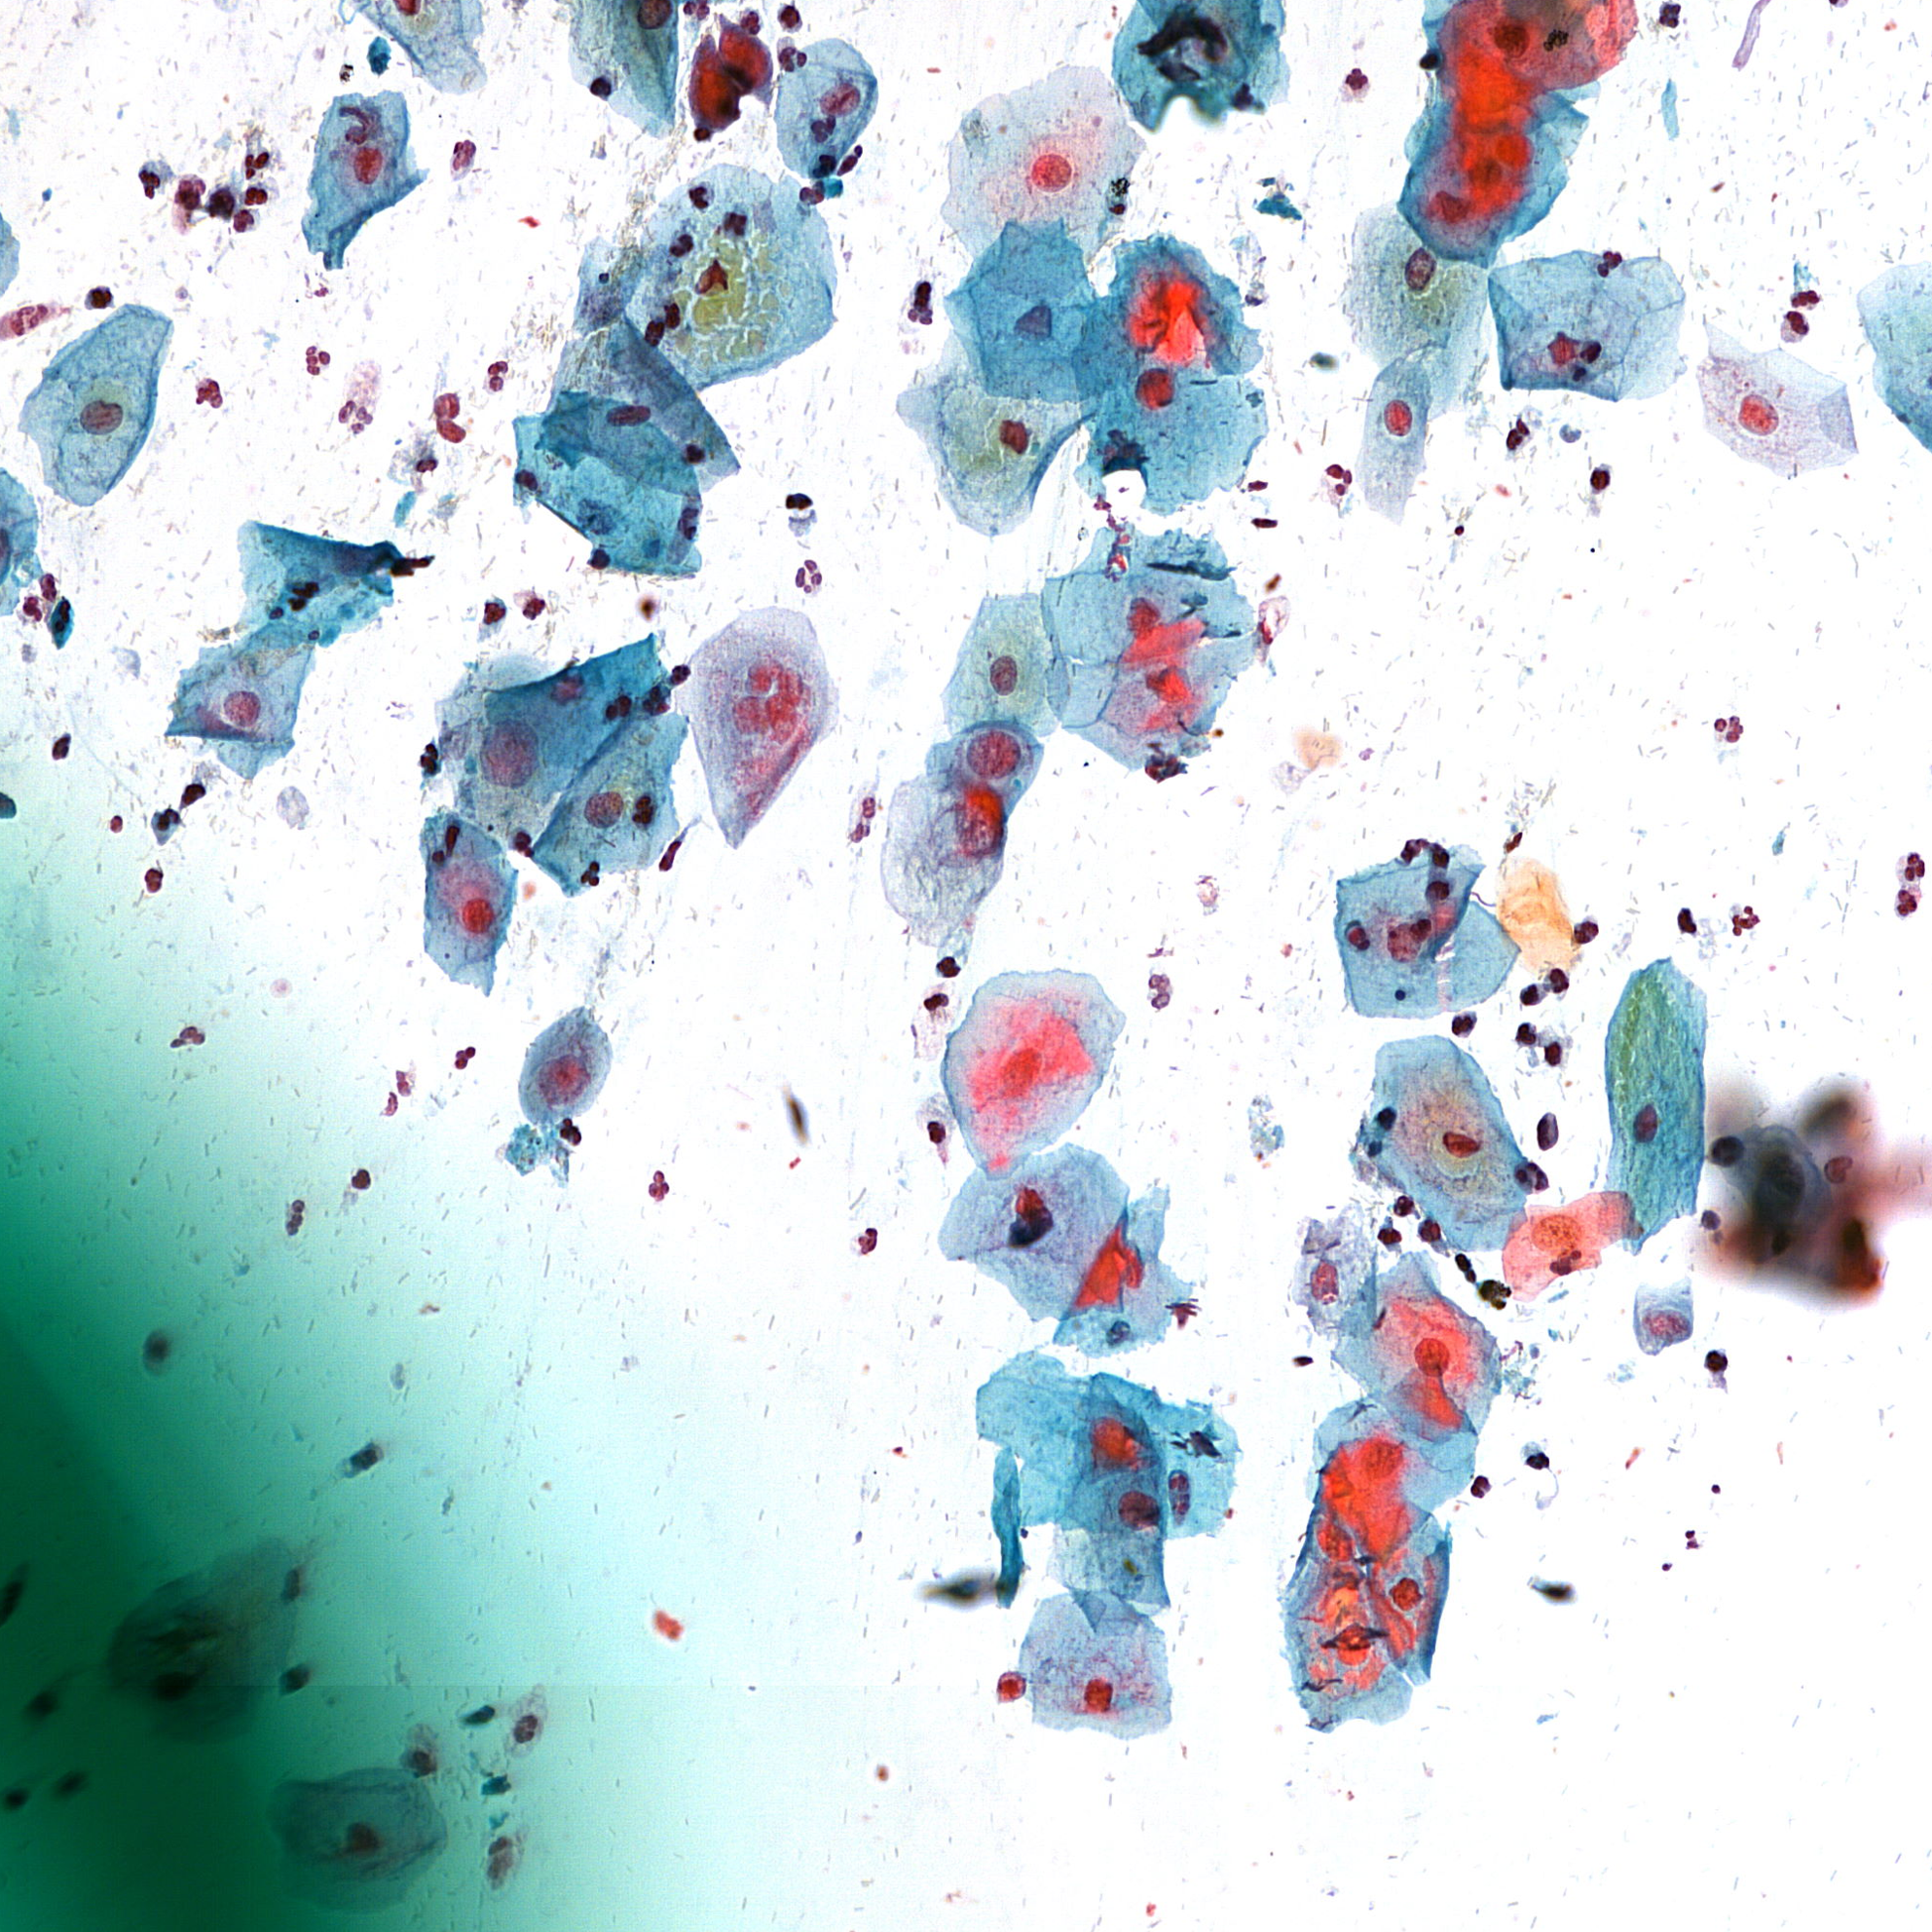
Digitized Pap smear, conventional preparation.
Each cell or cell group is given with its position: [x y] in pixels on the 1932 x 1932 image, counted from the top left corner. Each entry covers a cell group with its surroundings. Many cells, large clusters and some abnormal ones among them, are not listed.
1. Normal, NILM: [1197 56]
2. Normal, NILM: [820 87]
3. Normal, NILM: [356 176]
4. Normal, NILM: [1583 322]
5. Normal, NILM: [1413 342]
6. Normal, NILM: [106 400]
7. Normal, NILM: [1427 934]
8. Abnormal epithelial cells: [559 1076]